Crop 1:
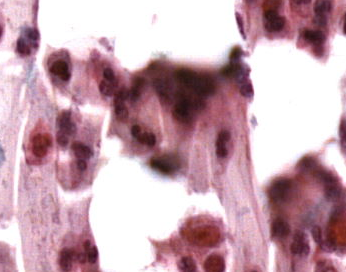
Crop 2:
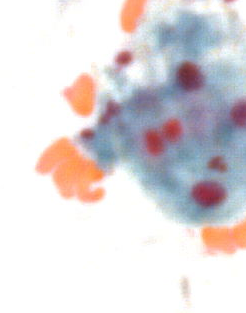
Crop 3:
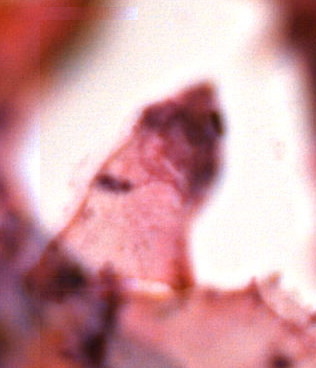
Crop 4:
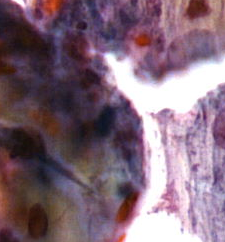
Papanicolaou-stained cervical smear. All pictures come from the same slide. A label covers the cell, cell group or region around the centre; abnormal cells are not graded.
Crop 1: not interpretable
Crop 2: not interpretable
Crop 3: not interpretable
Crop 4: not interpretable